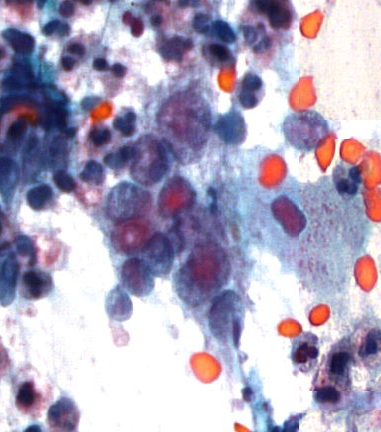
Cervical cytology (conventional smear), Papanicolaou stain.
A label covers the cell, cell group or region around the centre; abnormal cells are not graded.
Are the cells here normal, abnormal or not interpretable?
Abnormal epithelial cells.